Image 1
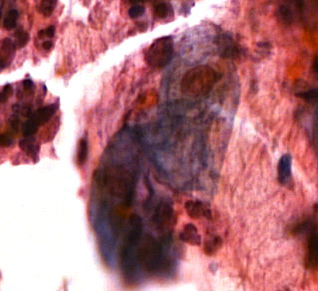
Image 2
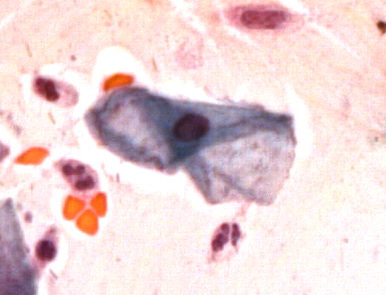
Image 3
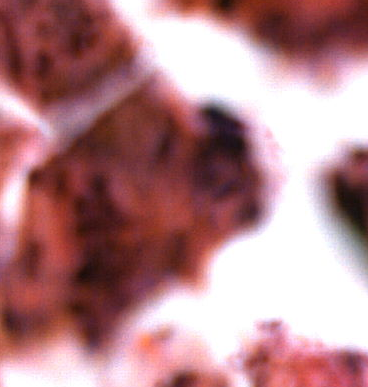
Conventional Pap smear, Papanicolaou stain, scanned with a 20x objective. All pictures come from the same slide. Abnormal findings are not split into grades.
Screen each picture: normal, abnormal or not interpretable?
Image 1: not suitable for evaluation
Image 2: negative for intraepithelial lesion or malignancy (NILM)
Image 3: not suitable for evaluation